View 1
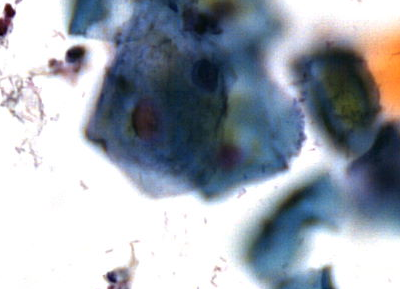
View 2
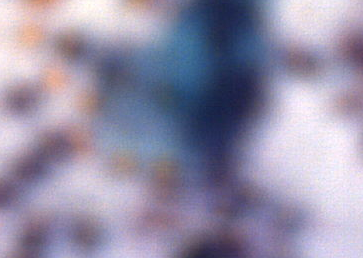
Papanicolaou-stained cervical smear.
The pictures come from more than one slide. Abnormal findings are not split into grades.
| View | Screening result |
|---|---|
| 1 | unsuitable for assessment |
| 2 | unsuitable for assessment |